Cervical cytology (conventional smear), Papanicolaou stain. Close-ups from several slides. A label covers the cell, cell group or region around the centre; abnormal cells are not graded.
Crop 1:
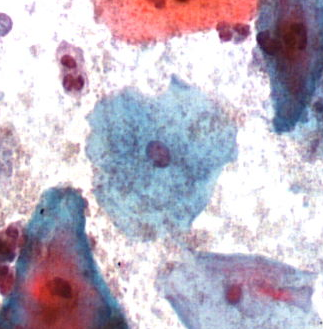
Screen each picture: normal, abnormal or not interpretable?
Negative for intraepithelial lesion or malignancy (NILM).
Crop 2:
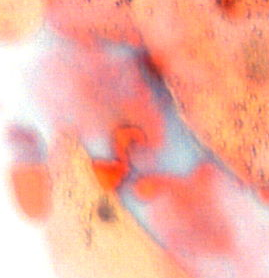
Not suitable for evaluation.
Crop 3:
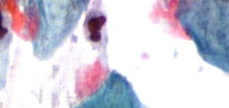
Read as not suitable for evaluation.
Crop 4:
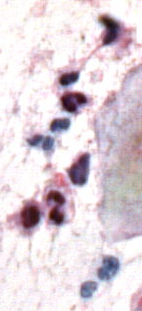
Seen here: not suitable for evaluation.
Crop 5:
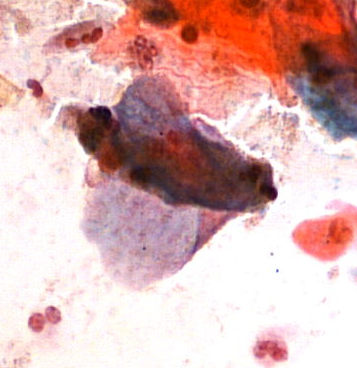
Negative for intraepithelial lesion or malignancy (NILM).
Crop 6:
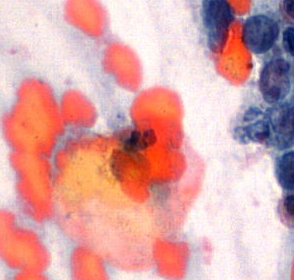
Interpretation: abnormal cells (epithelial cell abnormality).
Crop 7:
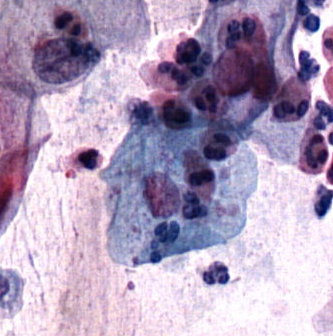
Read as abnormal cells (epithelial cell abnormality).
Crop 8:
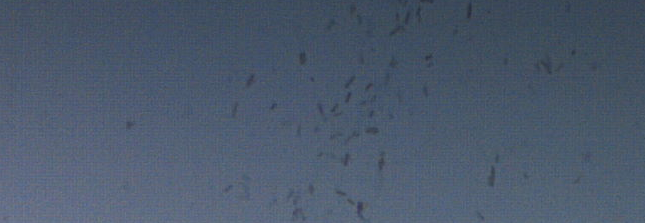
Classified as not suitable for evaluation.